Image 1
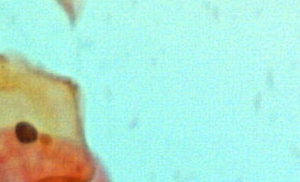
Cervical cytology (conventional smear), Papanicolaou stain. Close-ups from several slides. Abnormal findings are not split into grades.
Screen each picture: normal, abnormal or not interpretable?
Interpretation: normal cells (NILM).
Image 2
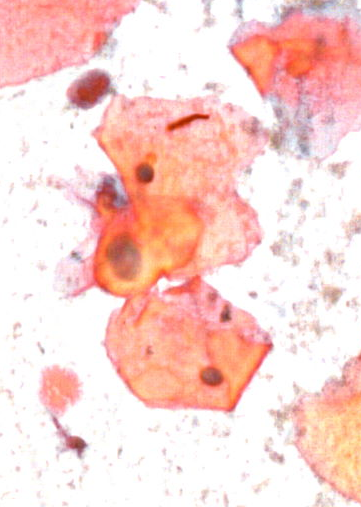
Read as normal cells (NILM).
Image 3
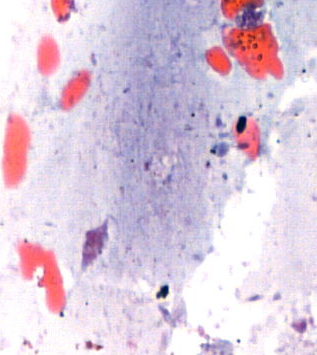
Not interpretable.